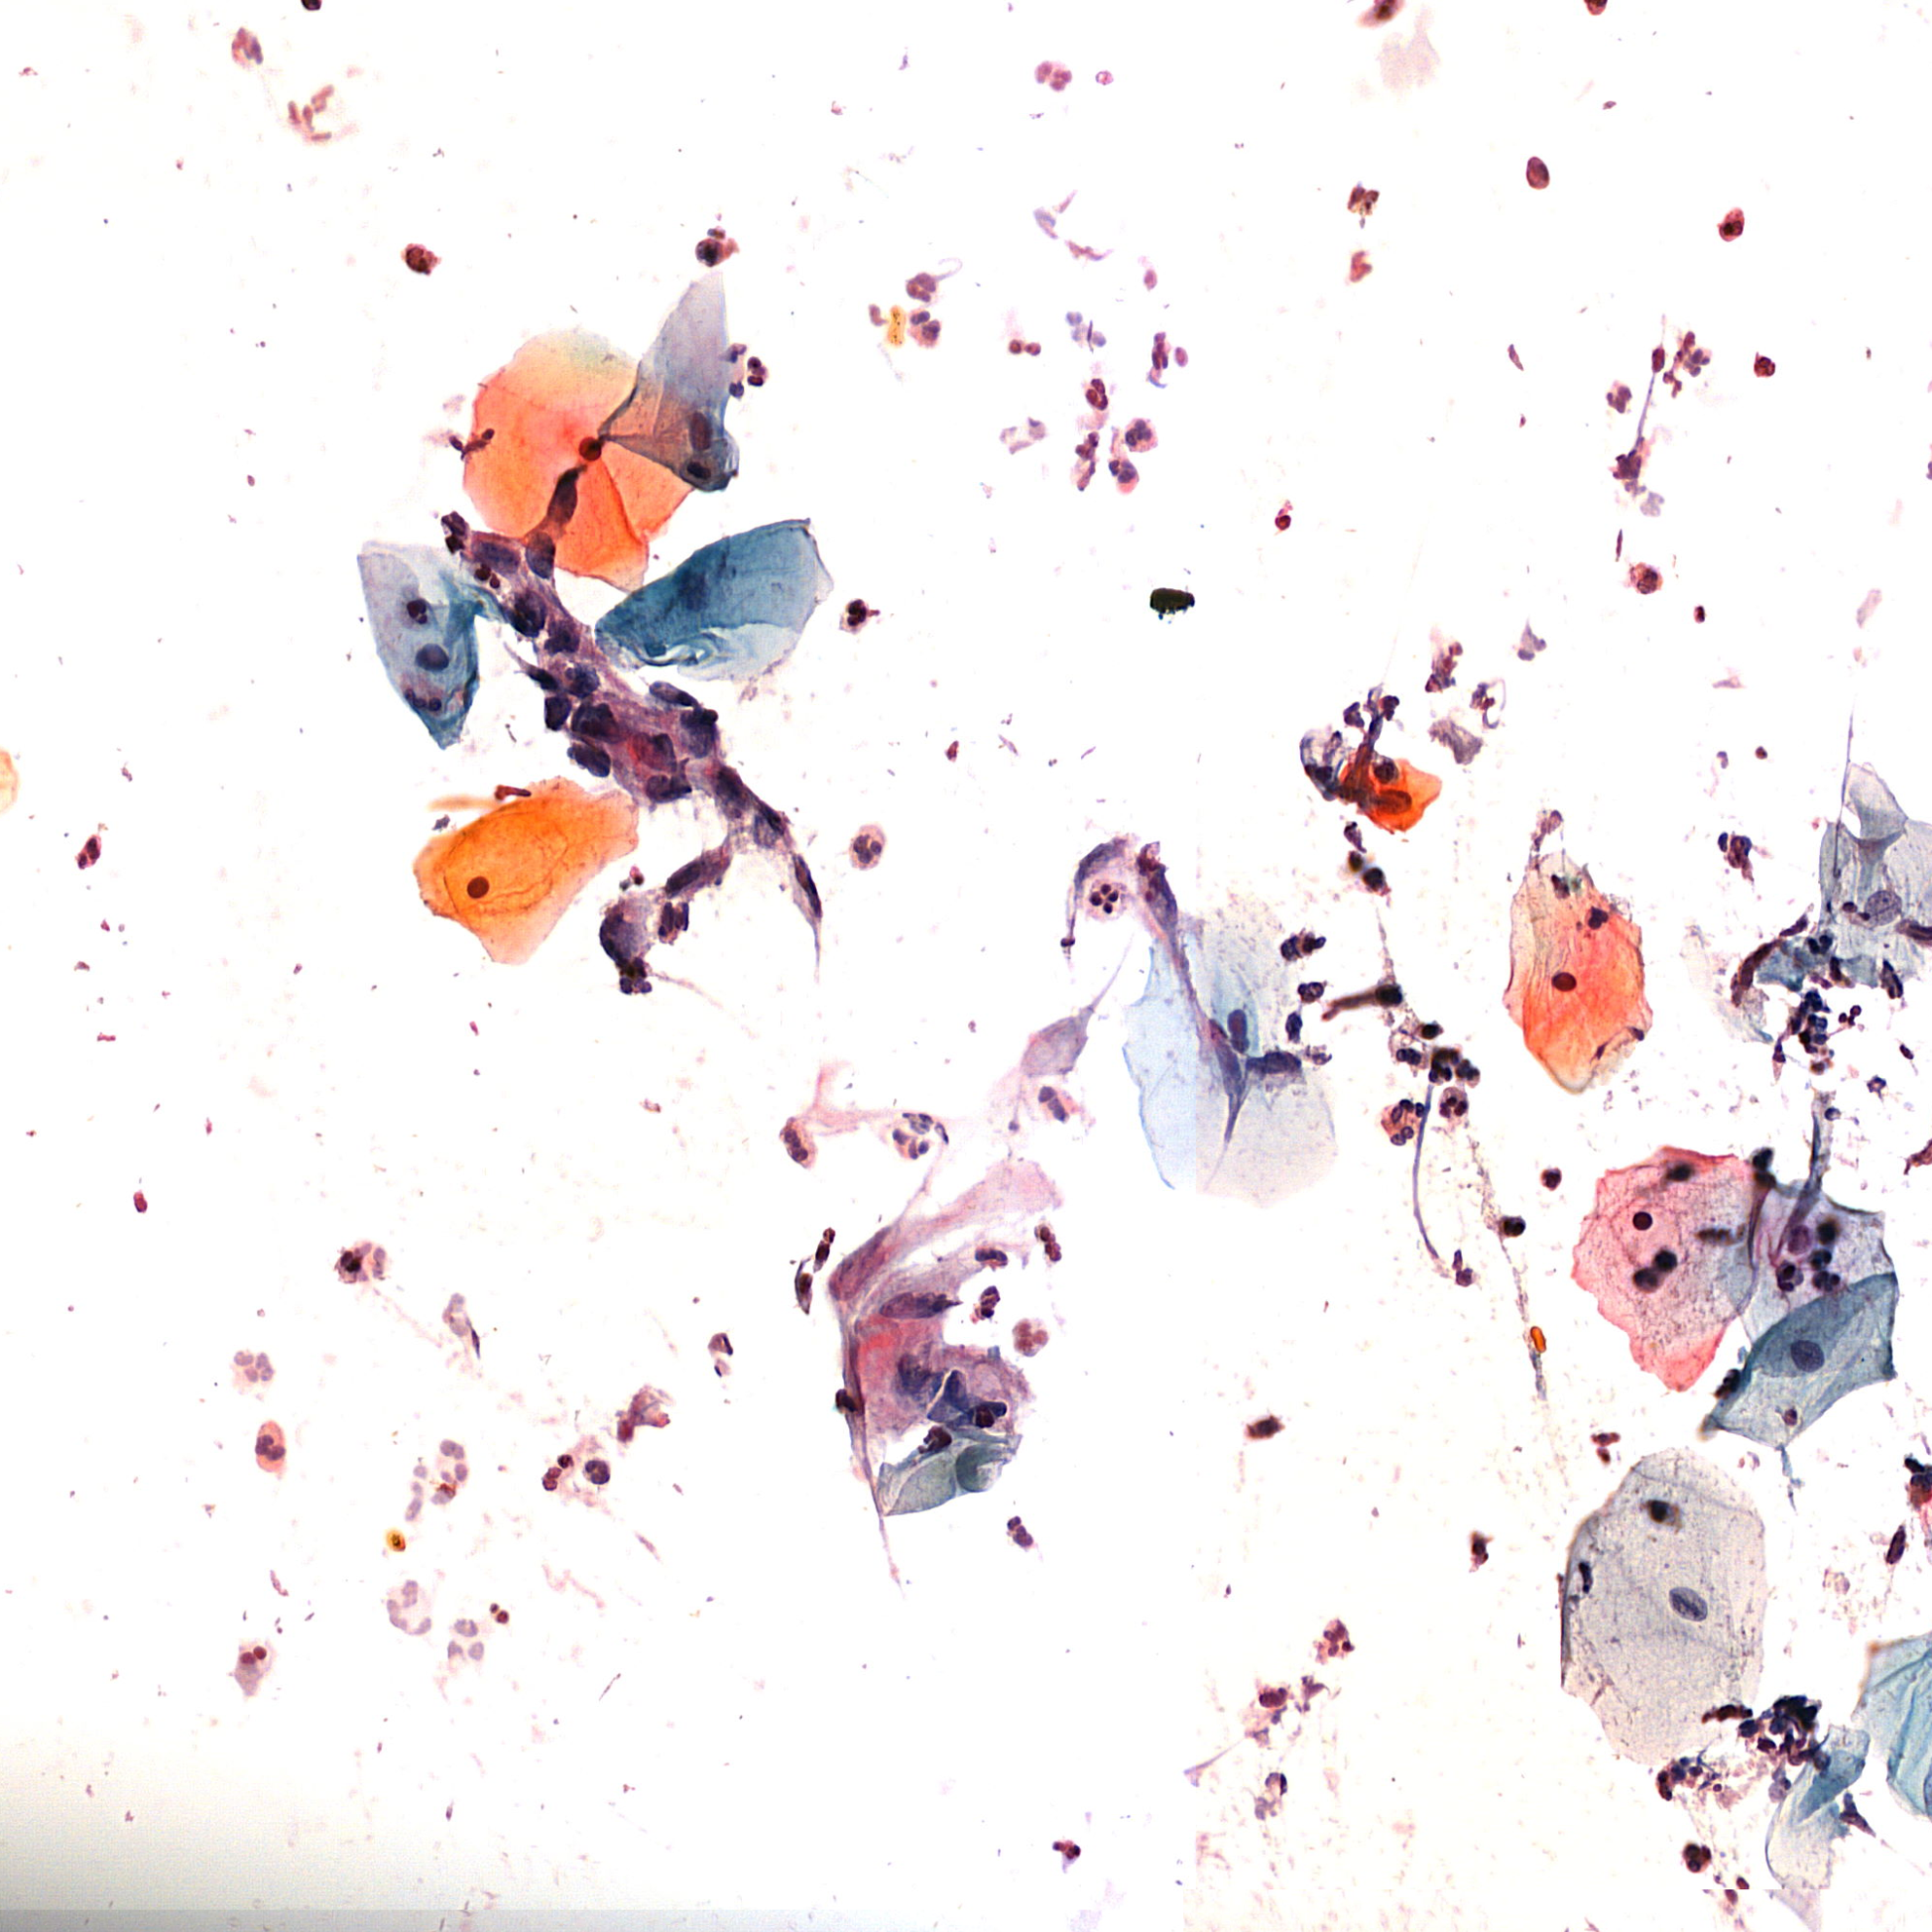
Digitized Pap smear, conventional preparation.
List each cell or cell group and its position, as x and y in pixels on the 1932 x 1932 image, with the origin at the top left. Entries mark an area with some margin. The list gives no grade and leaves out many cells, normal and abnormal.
Abnormal cells (epithelial cell abnormality) at x=1416, y=808
Normal cells (NILM) at x=1584, y=966
Normal cells (NILM) at x=1875, y=1236
Normal cells (NILM) at x=1676, y=1262
Normal cells (NILM) at x=1834, y=1332
Abnormal cells (epithelial cell abnormality) at x=933, y=1378
Normal cells (NILM) at x=1658, y=1619